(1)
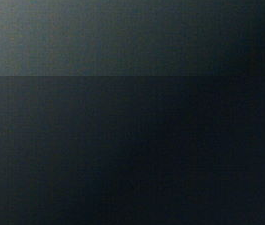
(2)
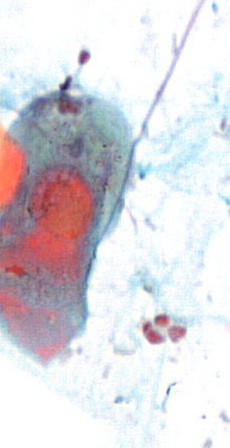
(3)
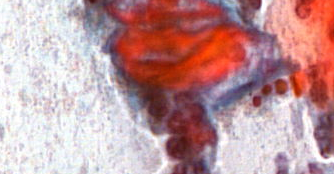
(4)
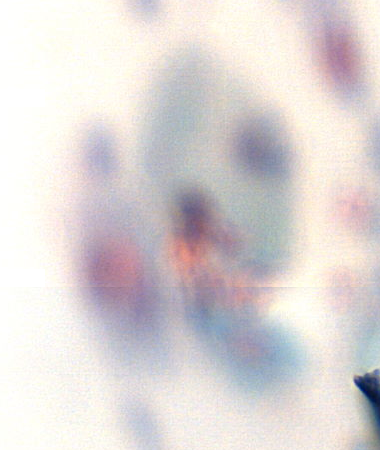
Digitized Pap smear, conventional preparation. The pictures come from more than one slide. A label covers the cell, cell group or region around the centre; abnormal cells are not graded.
Image 1: not suitable for evaluation
Image 2: epithelial cell abnormality
Image 3: not suitable for evaluation
Image 4: not suitable for evaluation